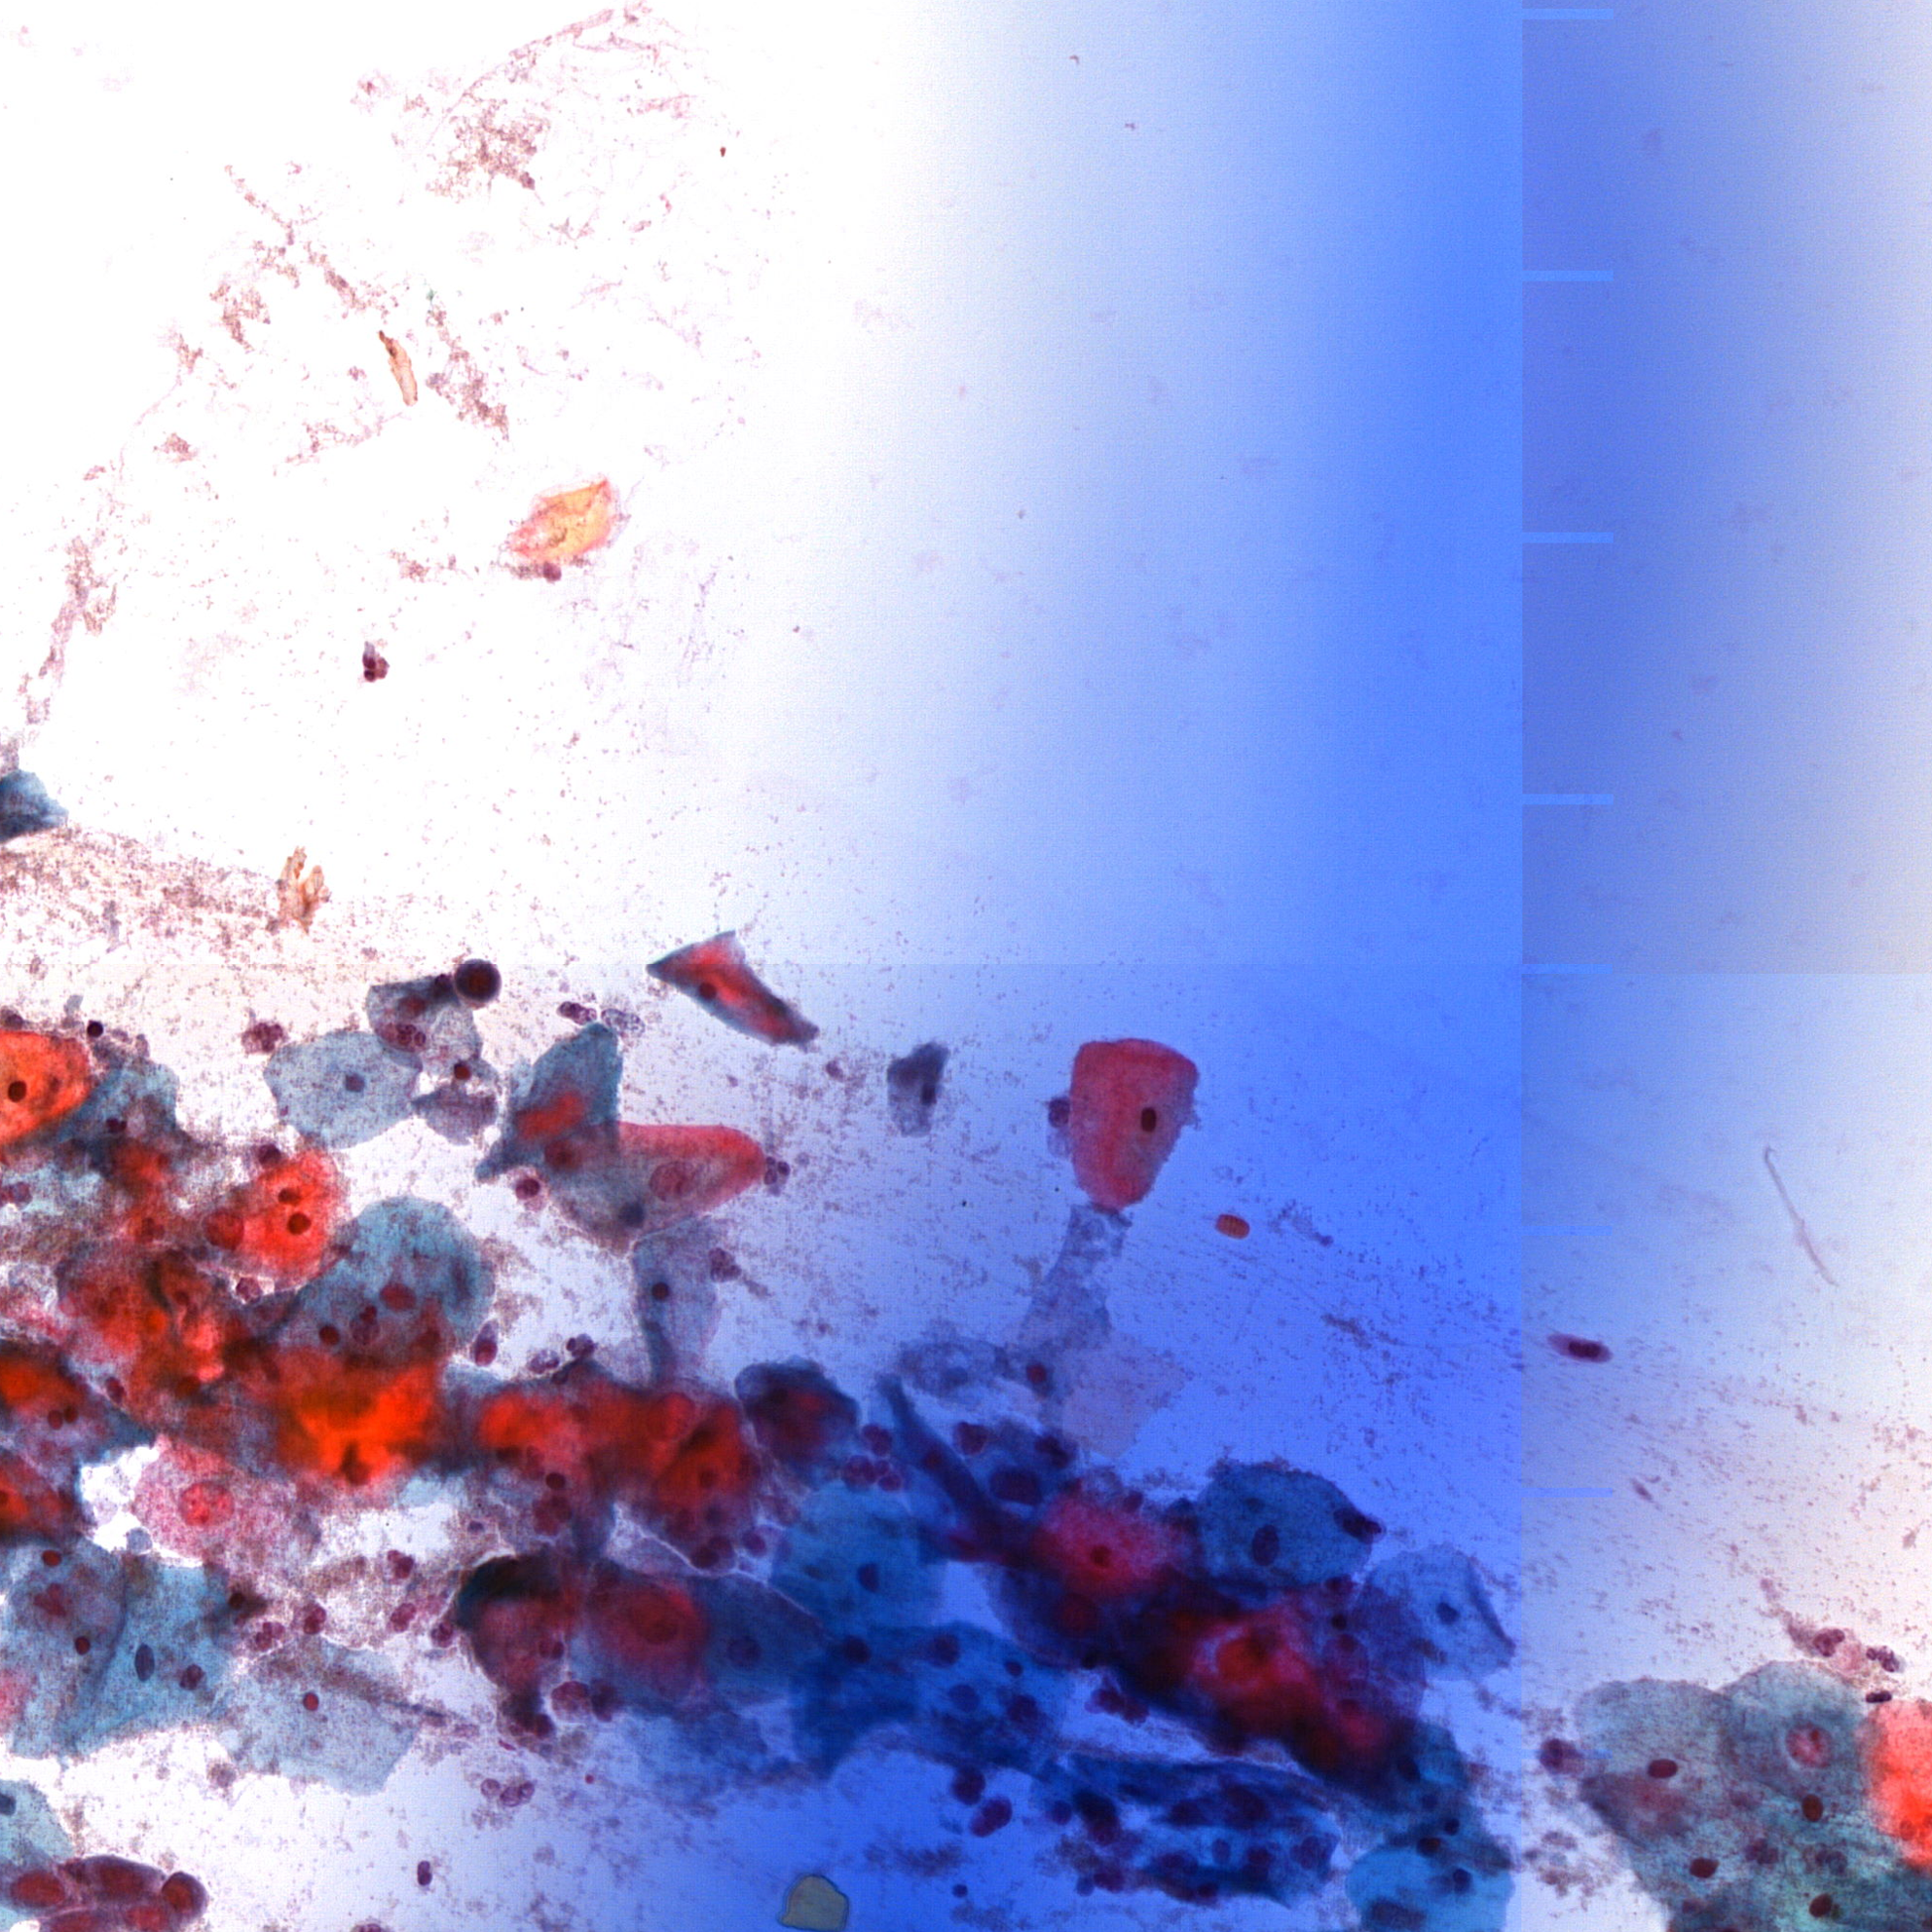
Conventional Pap smear, Papanicolaou stain, scanned with a 20x objective.
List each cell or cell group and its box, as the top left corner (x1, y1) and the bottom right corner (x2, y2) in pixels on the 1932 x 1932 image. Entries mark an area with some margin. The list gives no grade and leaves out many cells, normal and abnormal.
Abnormal epithelial cells: x1=524, y1=1031, x2=786, y2=1264
Unsuitable for assessment: x1=934, y1=1001, x2=1171, y2=1256; x1=1059, y1=1548, x2=1404, y2=1830